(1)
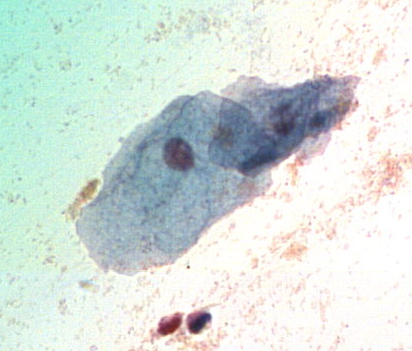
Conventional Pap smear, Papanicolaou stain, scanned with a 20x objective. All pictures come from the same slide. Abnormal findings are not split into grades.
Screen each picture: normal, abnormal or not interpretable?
Interpretation: no epithelial abnormality (NILM).
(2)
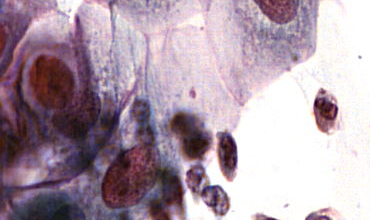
Interpretation: epithelial cell abnormality.
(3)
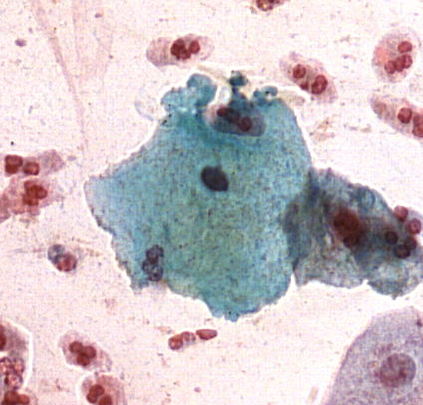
Interpretation: no epithelial abnormality (NILM).